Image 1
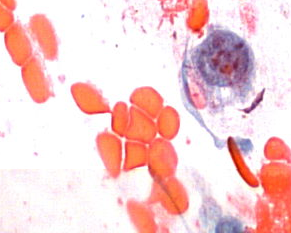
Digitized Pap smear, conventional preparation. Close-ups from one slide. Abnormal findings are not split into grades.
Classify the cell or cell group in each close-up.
Read as not interpretable.
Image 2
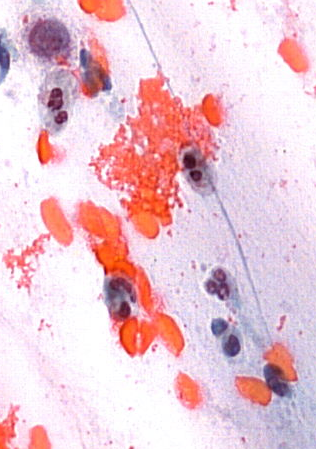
Not interpretable.
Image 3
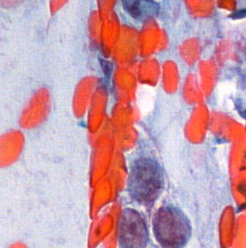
Interpretation: abnormal cells (epithelial cell abnormality).
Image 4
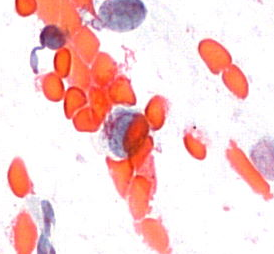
Classified as not interpretable.